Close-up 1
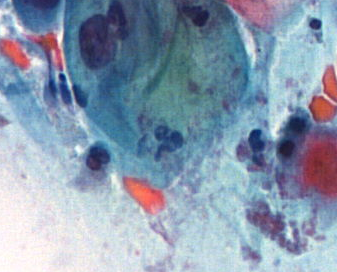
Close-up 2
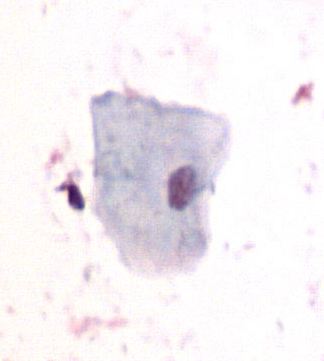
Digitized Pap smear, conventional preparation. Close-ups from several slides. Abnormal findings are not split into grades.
Close-up 1: abnormal epithelial cells
Close-up 2: normal, NILM